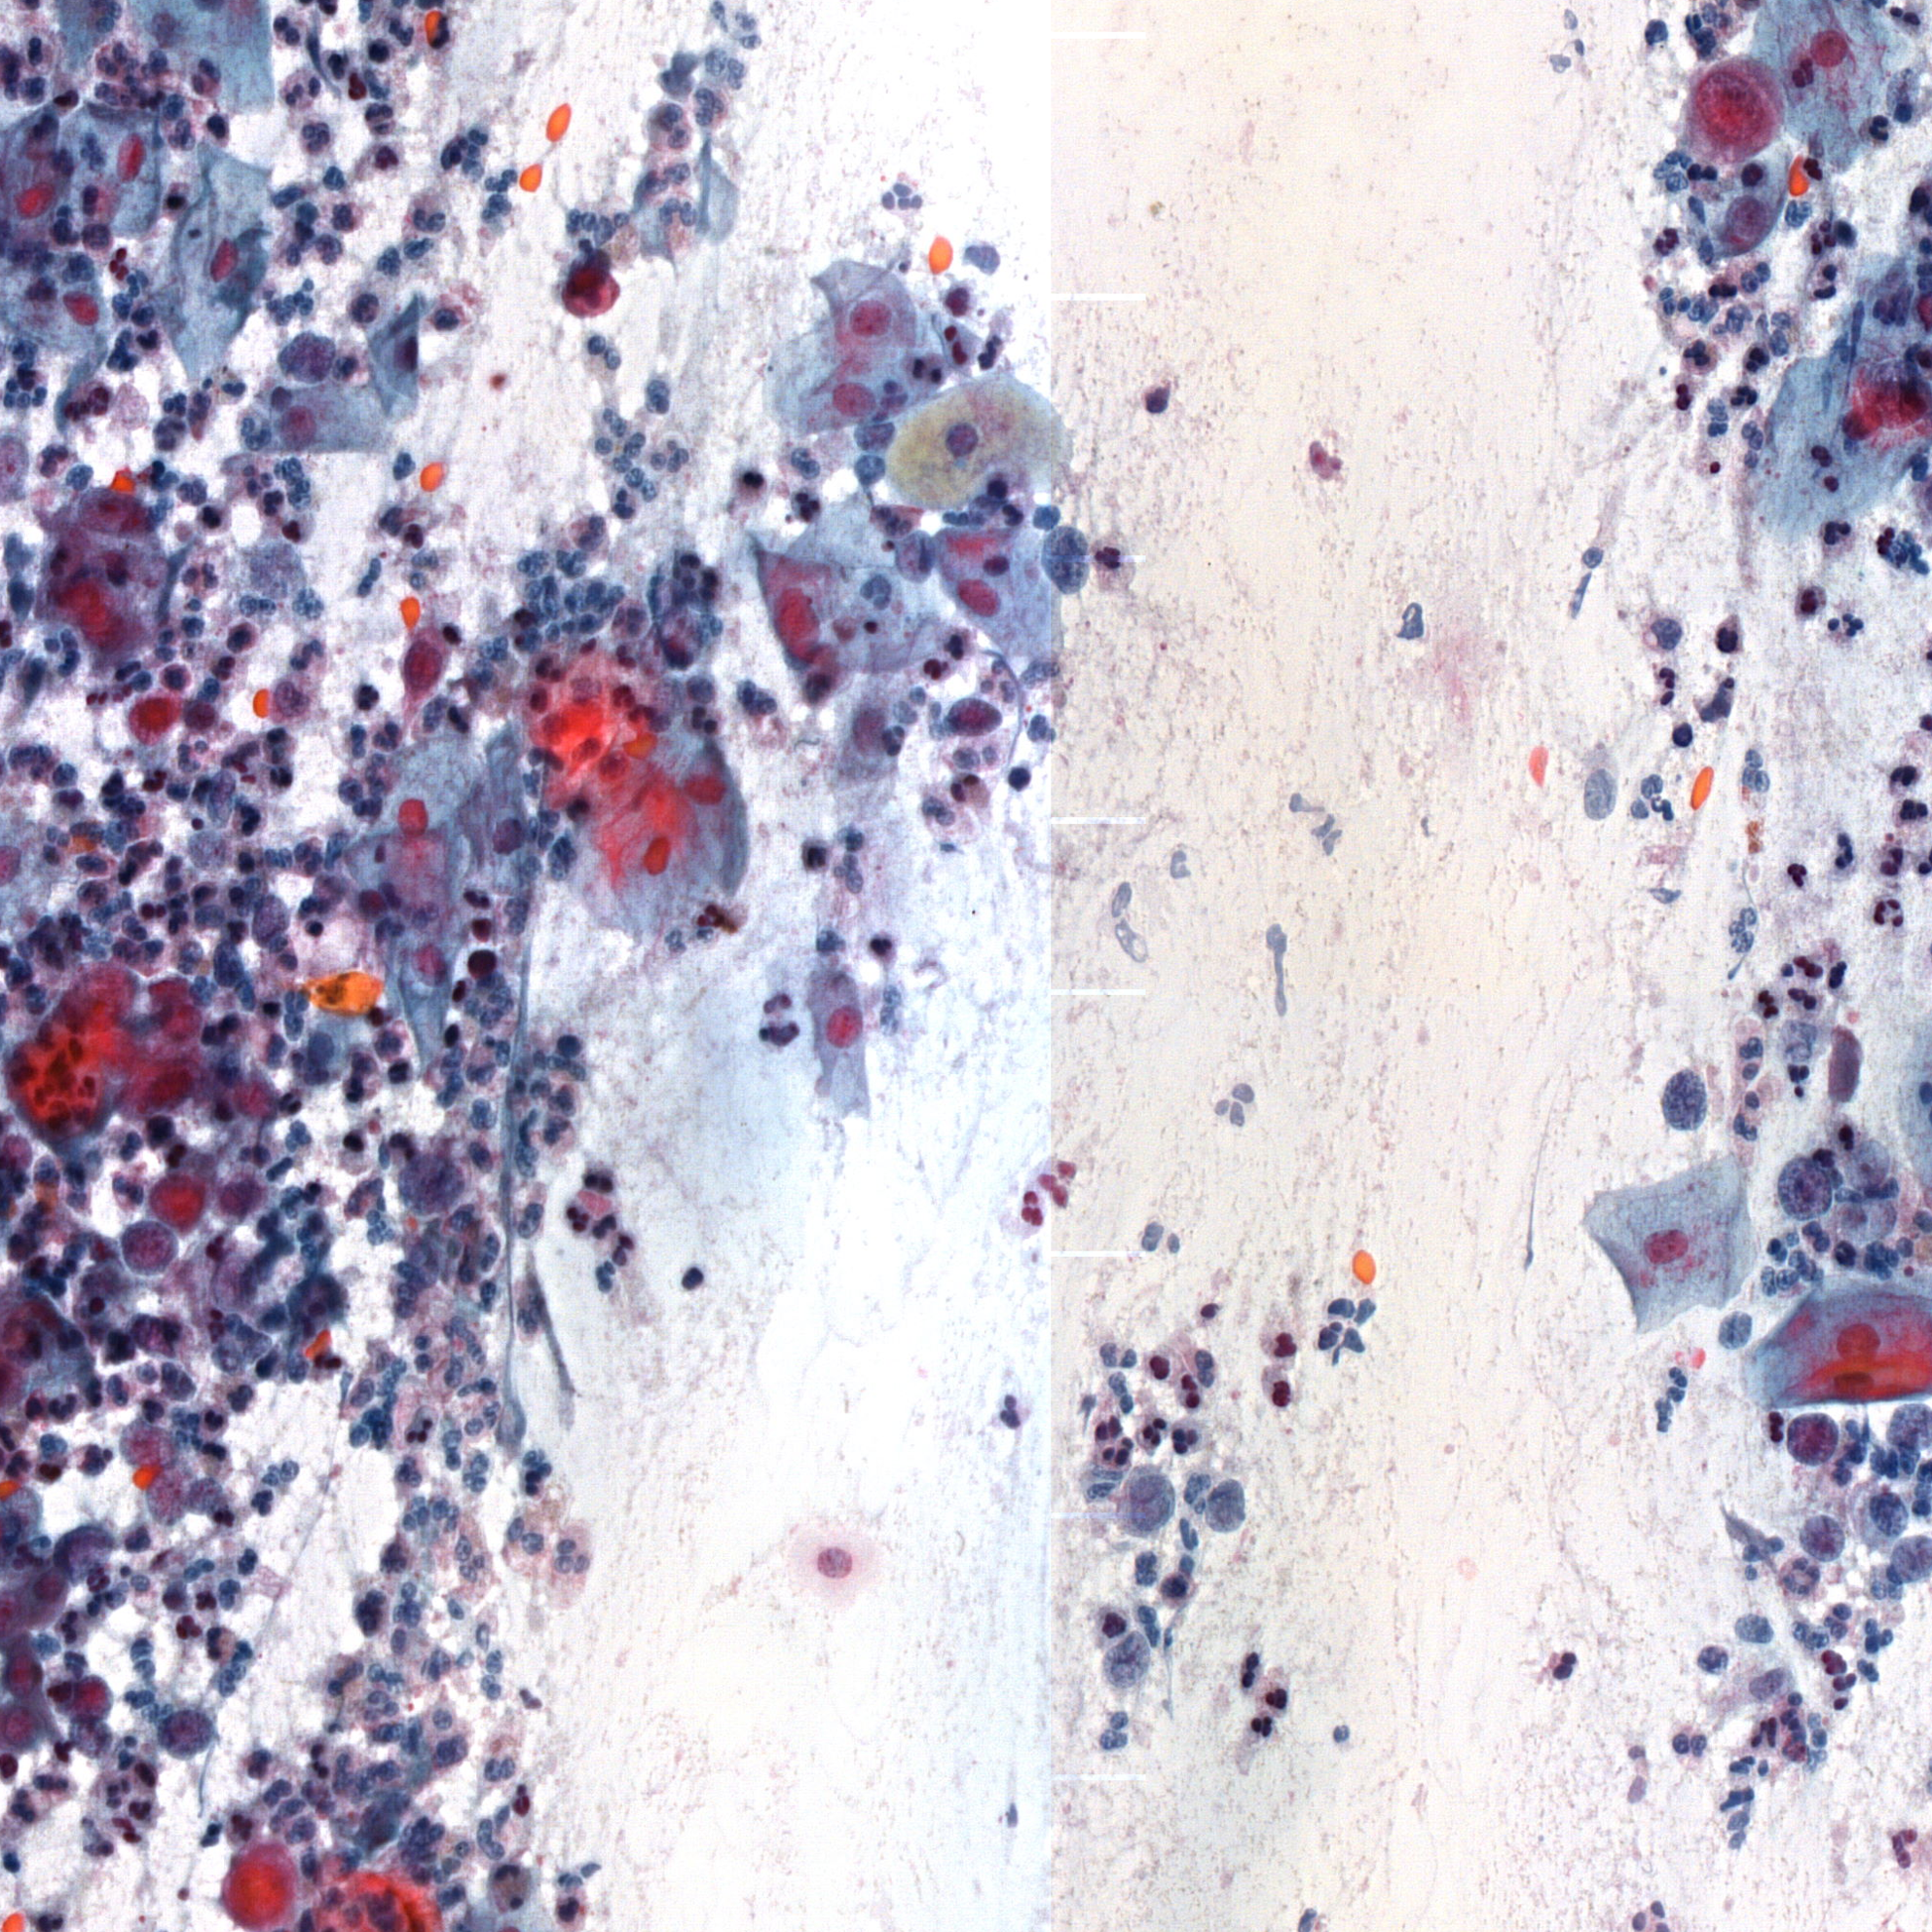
Papanicolaou-stained cervical smear.
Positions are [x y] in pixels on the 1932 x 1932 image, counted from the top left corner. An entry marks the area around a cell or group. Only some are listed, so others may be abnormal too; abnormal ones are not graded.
- [206 51]: normal cells (NILM)
- [40 268]: normal cells (NILM)
- [1031 444]: normal cells (NILM)
- [625 785]: normal cells (NILM)
- [395 1012]: not interpretable
- [60 1073]: epithelial cell abnormality
- [1675 1240]: normal cells (NILM)
- [17 1493]: not interpretable